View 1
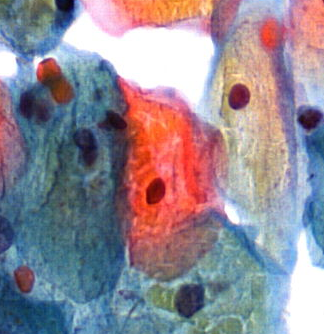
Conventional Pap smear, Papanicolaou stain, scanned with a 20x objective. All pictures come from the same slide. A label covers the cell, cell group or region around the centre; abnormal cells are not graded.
Negative for intraepithelial lesion or malignancy (NILM).
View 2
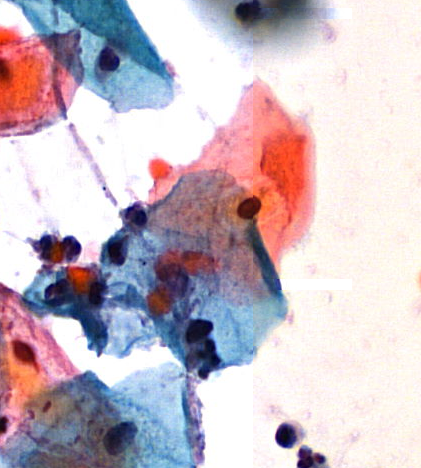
Negative for intraepithelial lesion or malignancy (NILM).